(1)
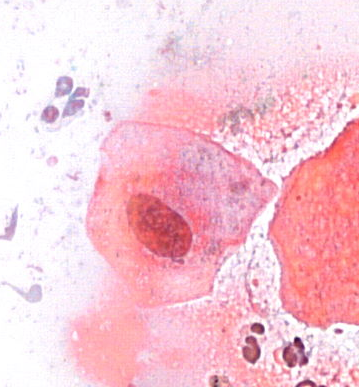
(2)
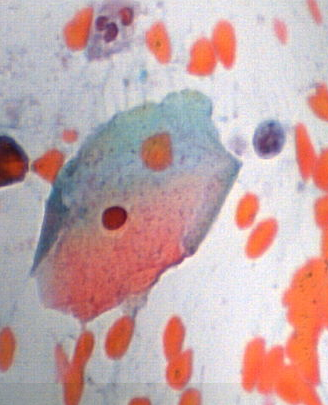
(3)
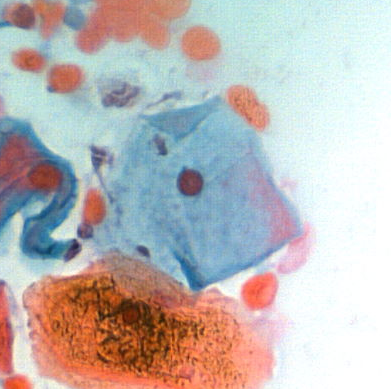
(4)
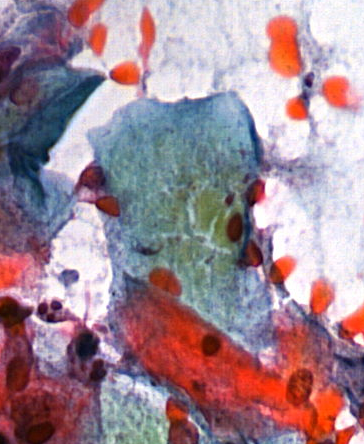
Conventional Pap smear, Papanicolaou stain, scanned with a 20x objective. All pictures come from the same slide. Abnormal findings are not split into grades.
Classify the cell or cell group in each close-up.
Image 1: epithelial cell abnormality
Image 2: negative for intraepithelial lesion or malignancy (NILM)
Image 3: negative for intraepithelial lesion or malignancy (NILM)
Image 4: negative for intraepithelial lesion or malignancy (NILM)